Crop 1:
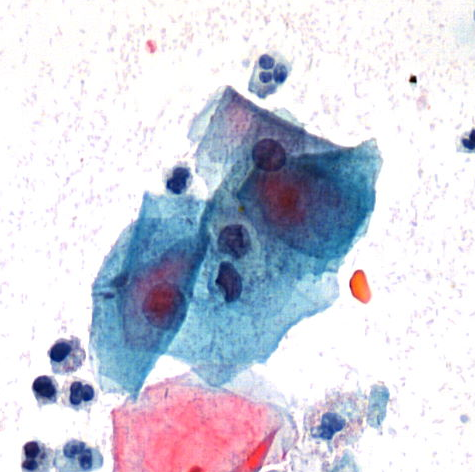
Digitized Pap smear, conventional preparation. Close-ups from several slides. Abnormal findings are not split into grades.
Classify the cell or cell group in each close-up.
Read as no epithelial abnormality (NILM).
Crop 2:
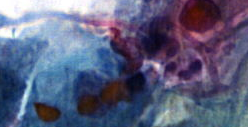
Classified as abnormal epithelial cells.
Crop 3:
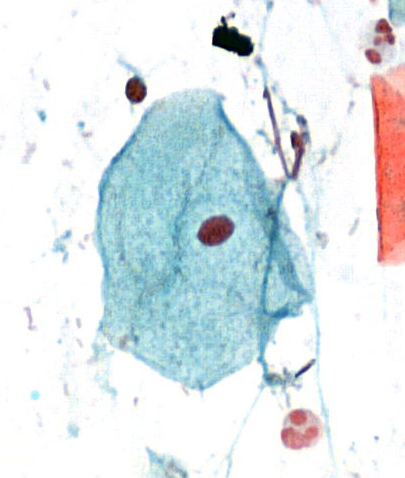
Classified as no epithelial abnormality (NILM).
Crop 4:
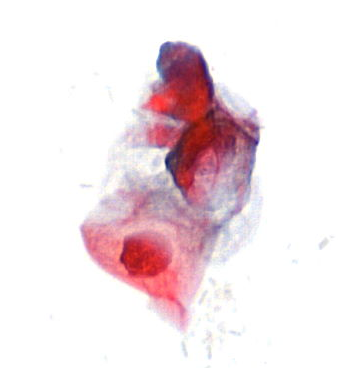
Seen here: abnormal epithelial cells.